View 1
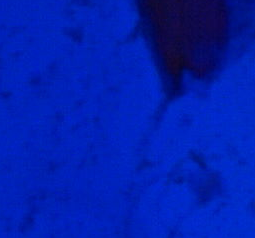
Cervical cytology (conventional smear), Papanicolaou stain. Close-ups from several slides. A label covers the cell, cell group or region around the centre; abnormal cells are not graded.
{"screening_result": "not interpretable"}
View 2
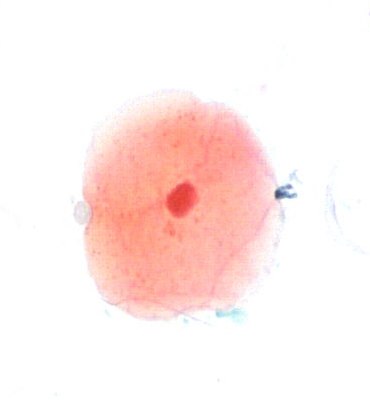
{"screening_result": "normal cells (NILM)"}
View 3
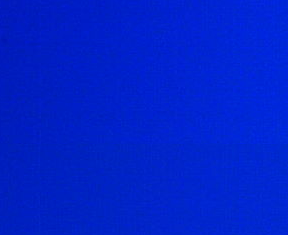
{"screening_result": "not interpretable"}
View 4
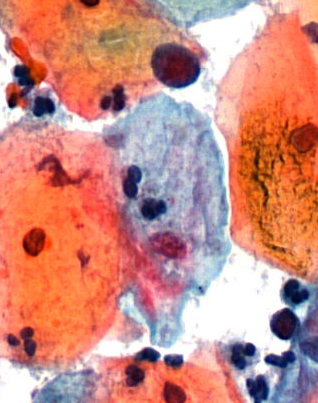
{"screening_result": "normal cells (NILM)"}